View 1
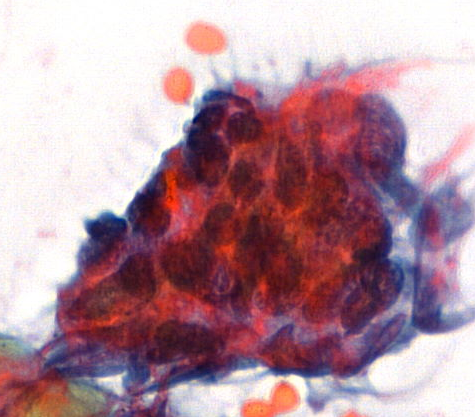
Digitized Pap smear, conventional preparation.
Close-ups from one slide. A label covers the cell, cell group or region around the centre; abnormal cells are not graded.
{"screening_result": "abnormal cells (epithelial cell abnormality)"}
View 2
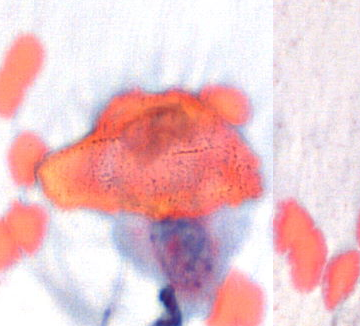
{"screening_result": "abnormal cells (epithelial cell abnormality)"}
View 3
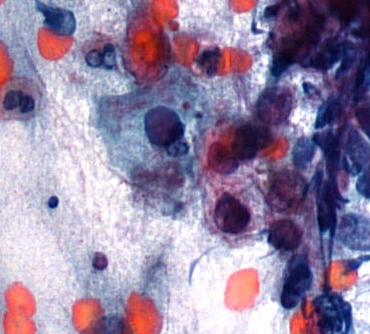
{"screening_result": "abnormal cells (epithelial cell abnormality)"}